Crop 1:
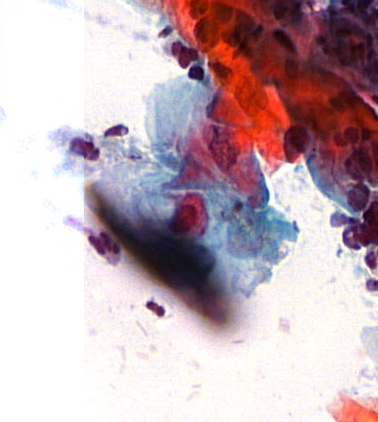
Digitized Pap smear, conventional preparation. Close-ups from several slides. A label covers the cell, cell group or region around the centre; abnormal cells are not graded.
Seen here: no epithelial abnormality (NILM).
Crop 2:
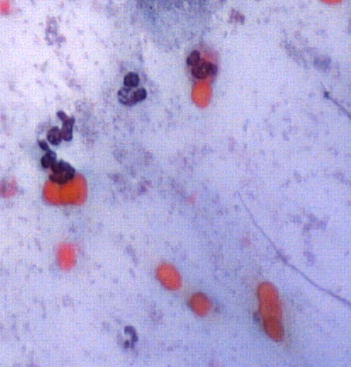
Read as not suitable for evaluation.
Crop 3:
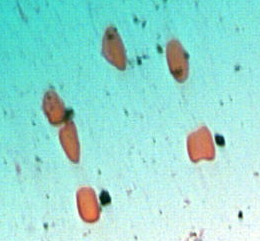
Interpretation: not suitable for evaluation.
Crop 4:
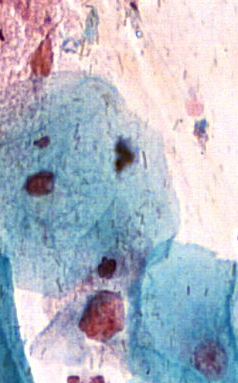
Classified as abnormal cells (epithelial cell abnormality).
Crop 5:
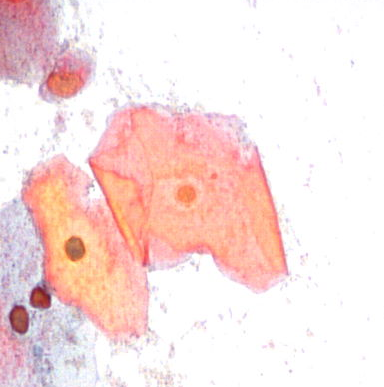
Seen here: no epithelial abnormality (NILM).
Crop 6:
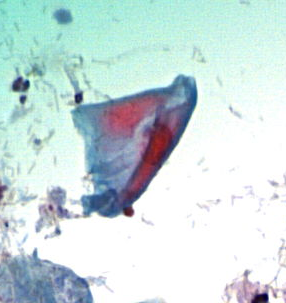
Not suitable for evaluation.
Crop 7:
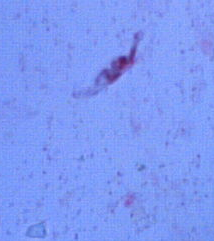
Seen here: not suitable for evaluation.
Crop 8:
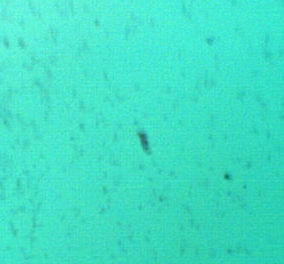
Seen here: not suitable for evaluation.